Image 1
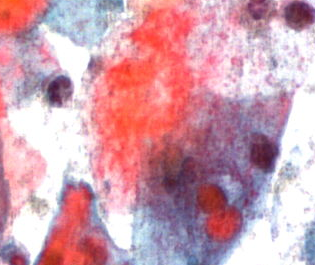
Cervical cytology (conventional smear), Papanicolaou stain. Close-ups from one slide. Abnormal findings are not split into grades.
Classified as not suitable for evaluation.
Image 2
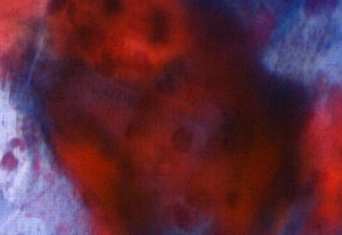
Normal cells (NILM).
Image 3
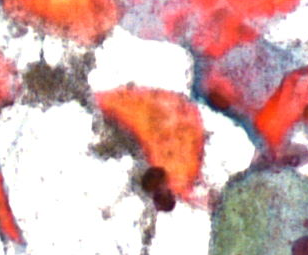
Not suitable for evaluation.
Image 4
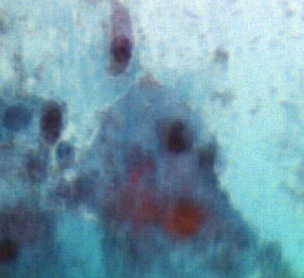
Read as not suitable for evaluation.
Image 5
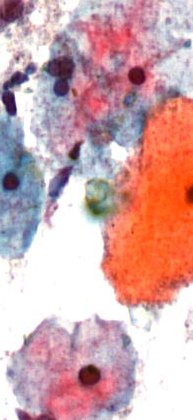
Classified as normal cells (NILM).
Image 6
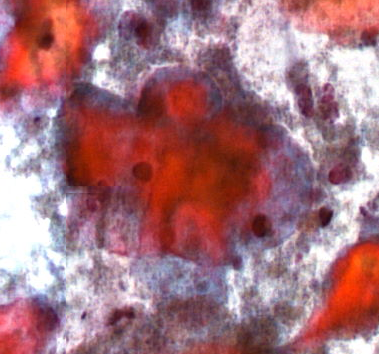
Normal cells (NILM).